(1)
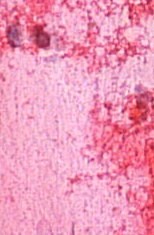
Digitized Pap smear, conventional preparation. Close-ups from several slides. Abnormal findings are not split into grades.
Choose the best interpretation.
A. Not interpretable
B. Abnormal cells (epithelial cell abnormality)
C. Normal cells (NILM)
A. Not interpretable
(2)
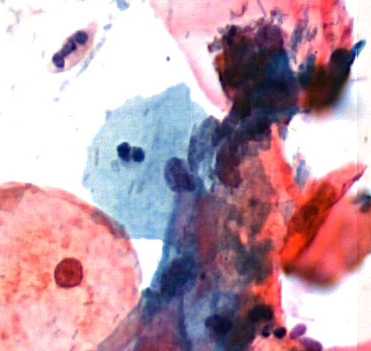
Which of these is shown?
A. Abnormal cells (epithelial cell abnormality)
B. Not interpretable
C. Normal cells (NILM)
C. Normal cells (NILM)
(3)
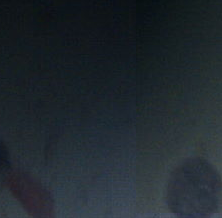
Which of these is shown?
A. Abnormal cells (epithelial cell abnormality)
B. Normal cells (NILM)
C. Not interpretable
C. Not interpretable